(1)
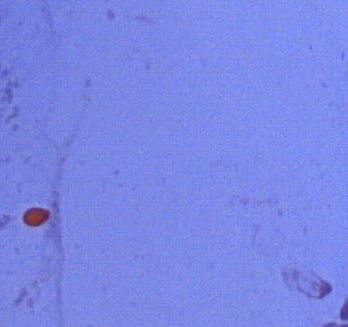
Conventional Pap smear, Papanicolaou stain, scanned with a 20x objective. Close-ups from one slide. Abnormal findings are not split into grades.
Seen here: not suitable for evaluation.
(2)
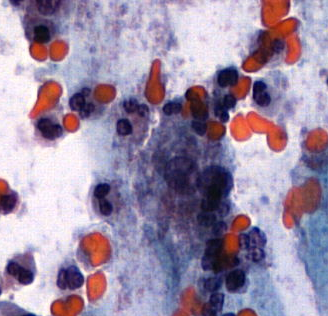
Read as not suitable for evaluation.
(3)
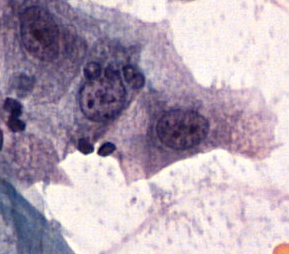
Abnormal epithelial cells.
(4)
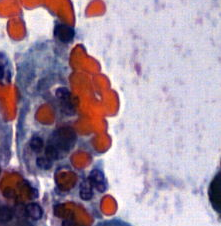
Read as not suitable for evaluation.
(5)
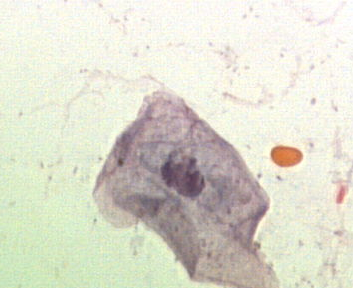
Not suitable for evaluation.
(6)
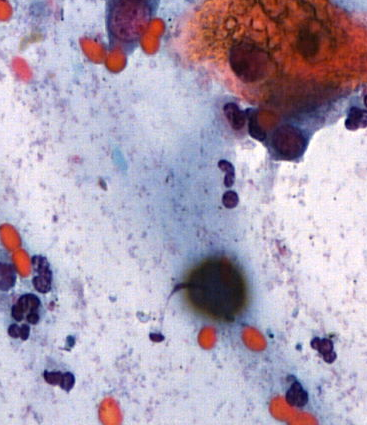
Not suitable for evaluation.
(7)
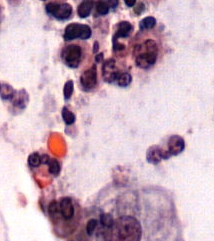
Read as not suitable for evaluation.
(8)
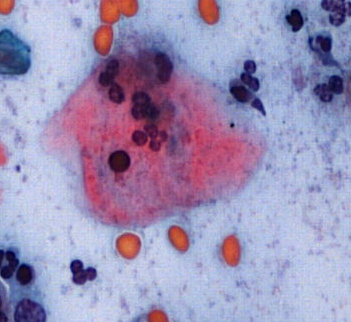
Interpretation: normal, NILM.